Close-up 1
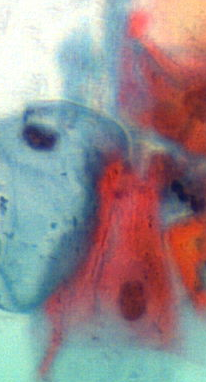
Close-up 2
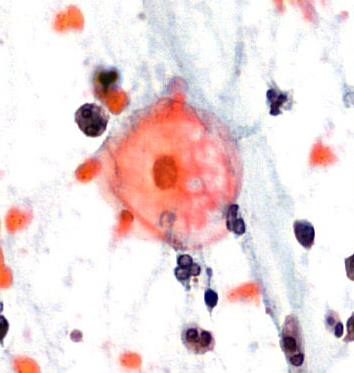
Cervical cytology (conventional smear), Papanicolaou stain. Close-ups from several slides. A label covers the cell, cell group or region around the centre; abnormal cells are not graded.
Close-up 1: not suitable for evaluation
Close-up 2: no epithelial abnormality (NILM)